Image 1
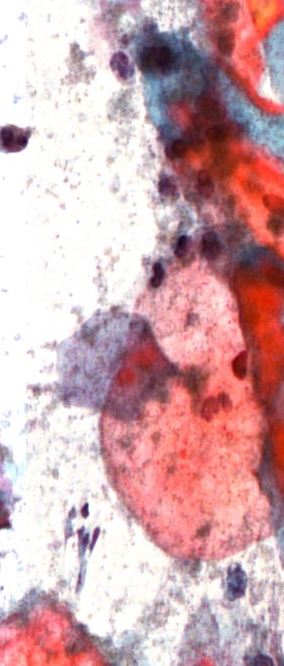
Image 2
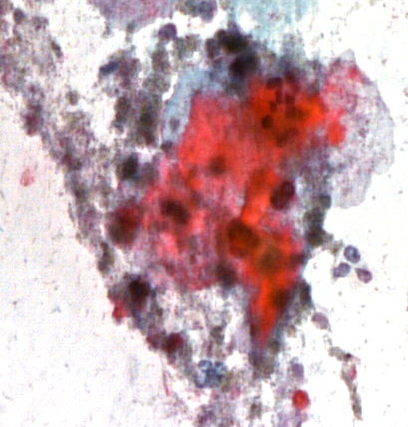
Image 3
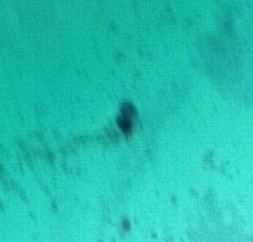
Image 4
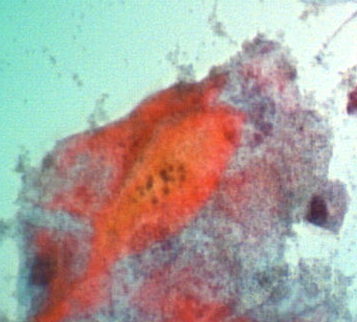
Cervical cytology (conventional smear), Papanicolaou stain.
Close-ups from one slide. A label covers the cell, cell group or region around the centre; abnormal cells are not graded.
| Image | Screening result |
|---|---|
| 1 | negative for intraepithelial lesion or malignancy (NILM) |
| 2 | unsuitable for assessment |
| 3 | unsuitable for assessment |
| 4 | unsuitable for assessment |